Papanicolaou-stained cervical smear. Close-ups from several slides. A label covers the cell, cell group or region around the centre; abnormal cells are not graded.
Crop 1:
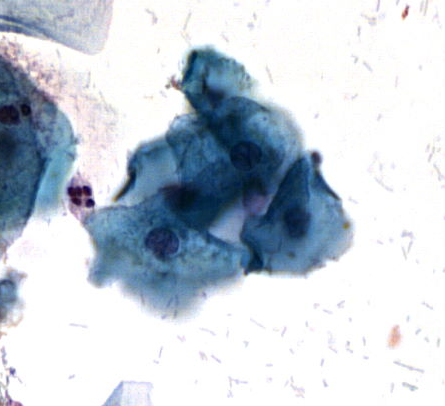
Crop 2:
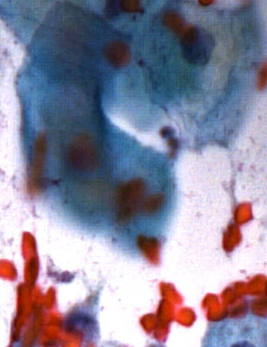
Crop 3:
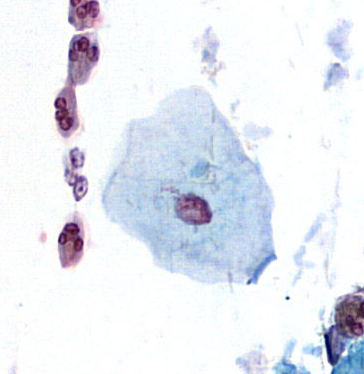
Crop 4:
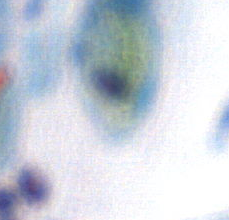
Crop 1: no epithelial abnormality (NILM)
Crop 2: no epithelial abnormality (NILM)
Crop 3: no epithelial abnormality (NILM)
Crop 4: not suitable for evaluation